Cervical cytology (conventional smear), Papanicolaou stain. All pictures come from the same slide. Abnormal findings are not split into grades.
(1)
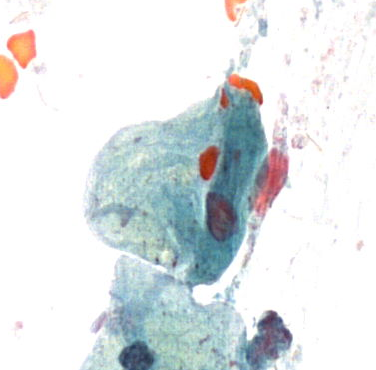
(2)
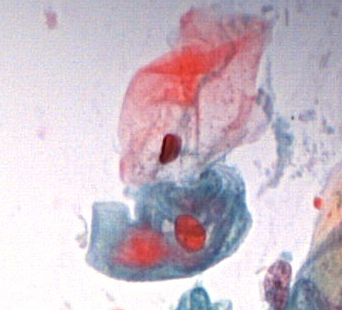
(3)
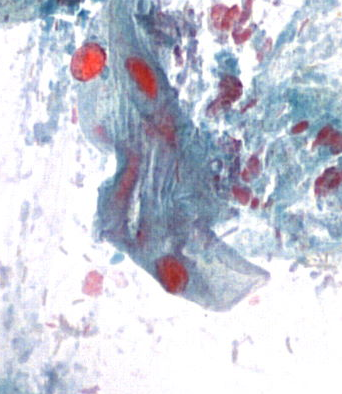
Image 1: epithelial cell abnormality
Image 2: normal cells (NILM)
Image 3: normal cells (NILM)